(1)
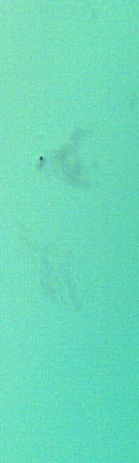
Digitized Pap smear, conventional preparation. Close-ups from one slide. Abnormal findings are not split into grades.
Seen here: unsuitable for assessment.
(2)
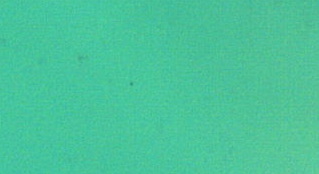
Classified as unsuitable for assessment.
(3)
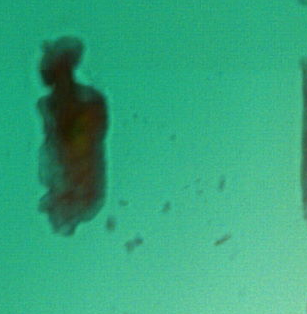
Interpretation: unsuitable for assessment.
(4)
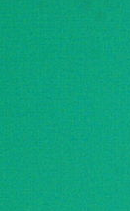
Seen here: unsuitable for assessment.
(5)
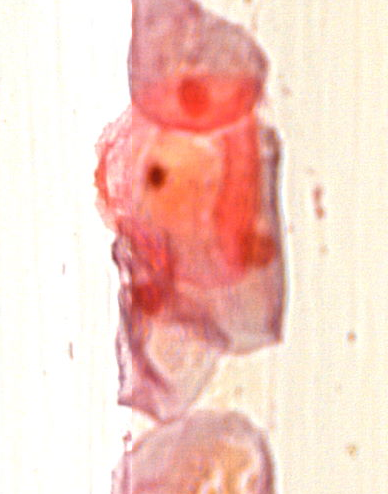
Unsuitable for assessment.
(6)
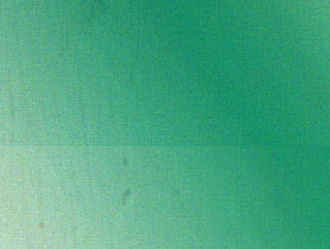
Classified as unsuitable for assessment.